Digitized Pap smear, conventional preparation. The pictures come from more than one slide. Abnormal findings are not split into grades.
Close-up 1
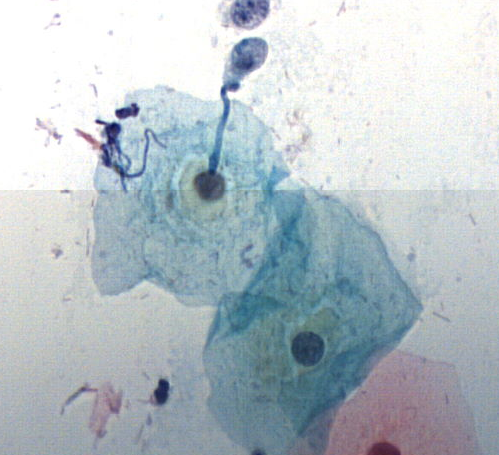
Normal cells (NILM).
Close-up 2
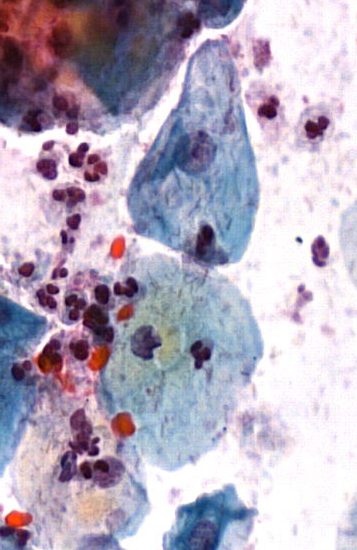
Seen here: normal cells (NILM).